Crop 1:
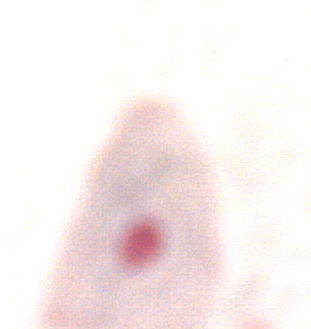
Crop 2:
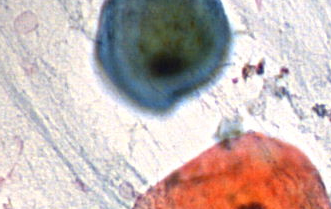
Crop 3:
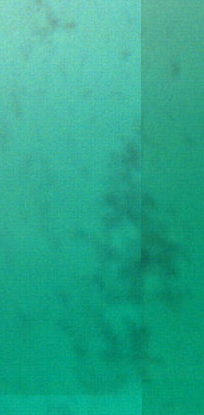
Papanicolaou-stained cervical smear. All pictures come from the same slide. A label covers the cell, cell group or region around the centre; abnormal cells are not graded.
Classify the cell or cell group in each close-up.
Crop 1: unsuitable for assessment
Crop 2: unsuitable for assessment
Crop 3: unsuitable for assessment